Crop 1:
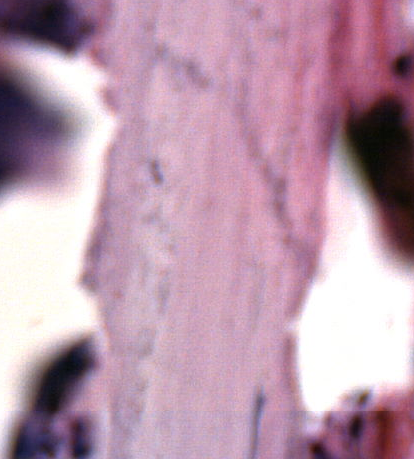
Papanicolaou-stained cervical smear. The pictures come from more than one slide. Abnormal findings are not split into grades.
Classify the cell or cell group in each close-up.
Interpretation: not interpretable.
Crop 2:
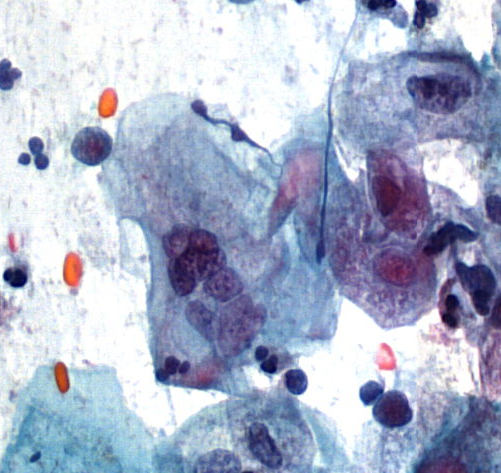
Interpretation: abnormal cells (epithelial cell abnormality).
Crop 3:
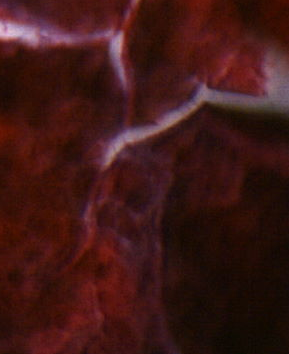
Not interpretable.
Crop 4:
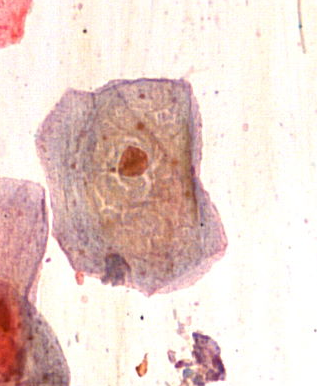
Read as negative for intraepithelial lesion or malignancy (NILM).